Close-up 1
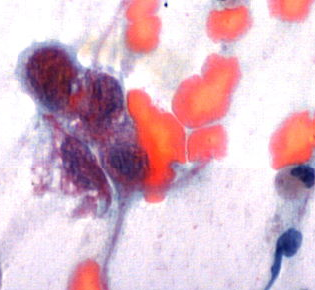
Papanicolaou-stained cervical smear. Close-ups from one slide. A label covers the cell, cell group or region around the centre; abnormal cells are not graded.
Seen here: abnormal cells (epithelial cell abnormality).
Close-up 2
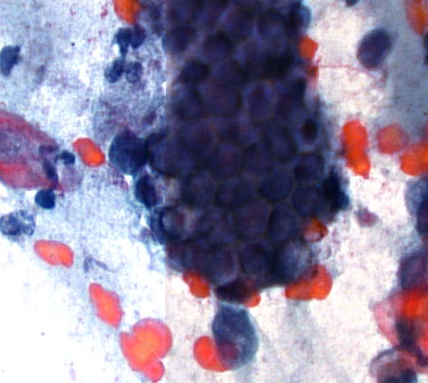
Interpretation: abnormal cells (epithelial cell abnormality).
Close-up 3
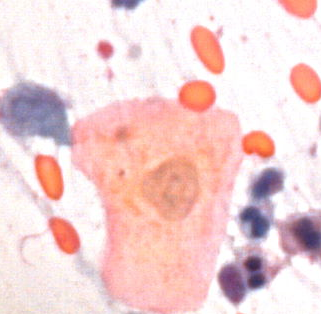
Abnormal cells (epithelial cell abnormality).